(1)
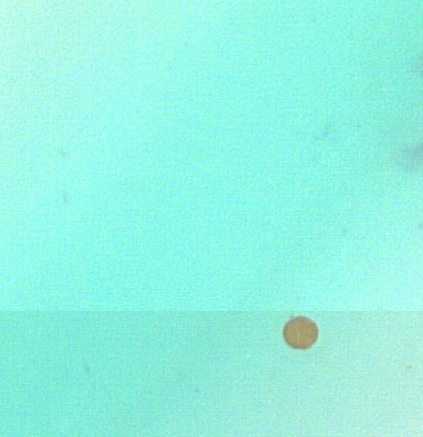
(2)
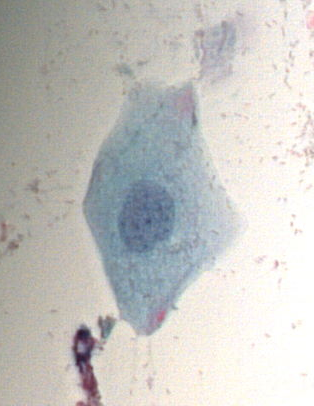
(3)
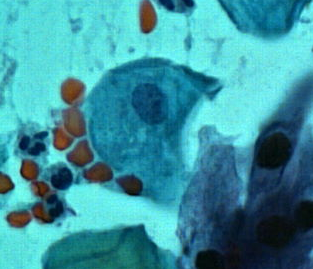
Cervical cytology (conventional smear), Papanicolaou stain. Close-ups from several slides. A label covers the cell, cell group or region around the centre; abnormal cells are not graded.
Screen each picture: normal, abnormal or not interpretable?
Image 1: not interpretable
Image 2: abnormal epithelial cells
Image 3: normal, NILM